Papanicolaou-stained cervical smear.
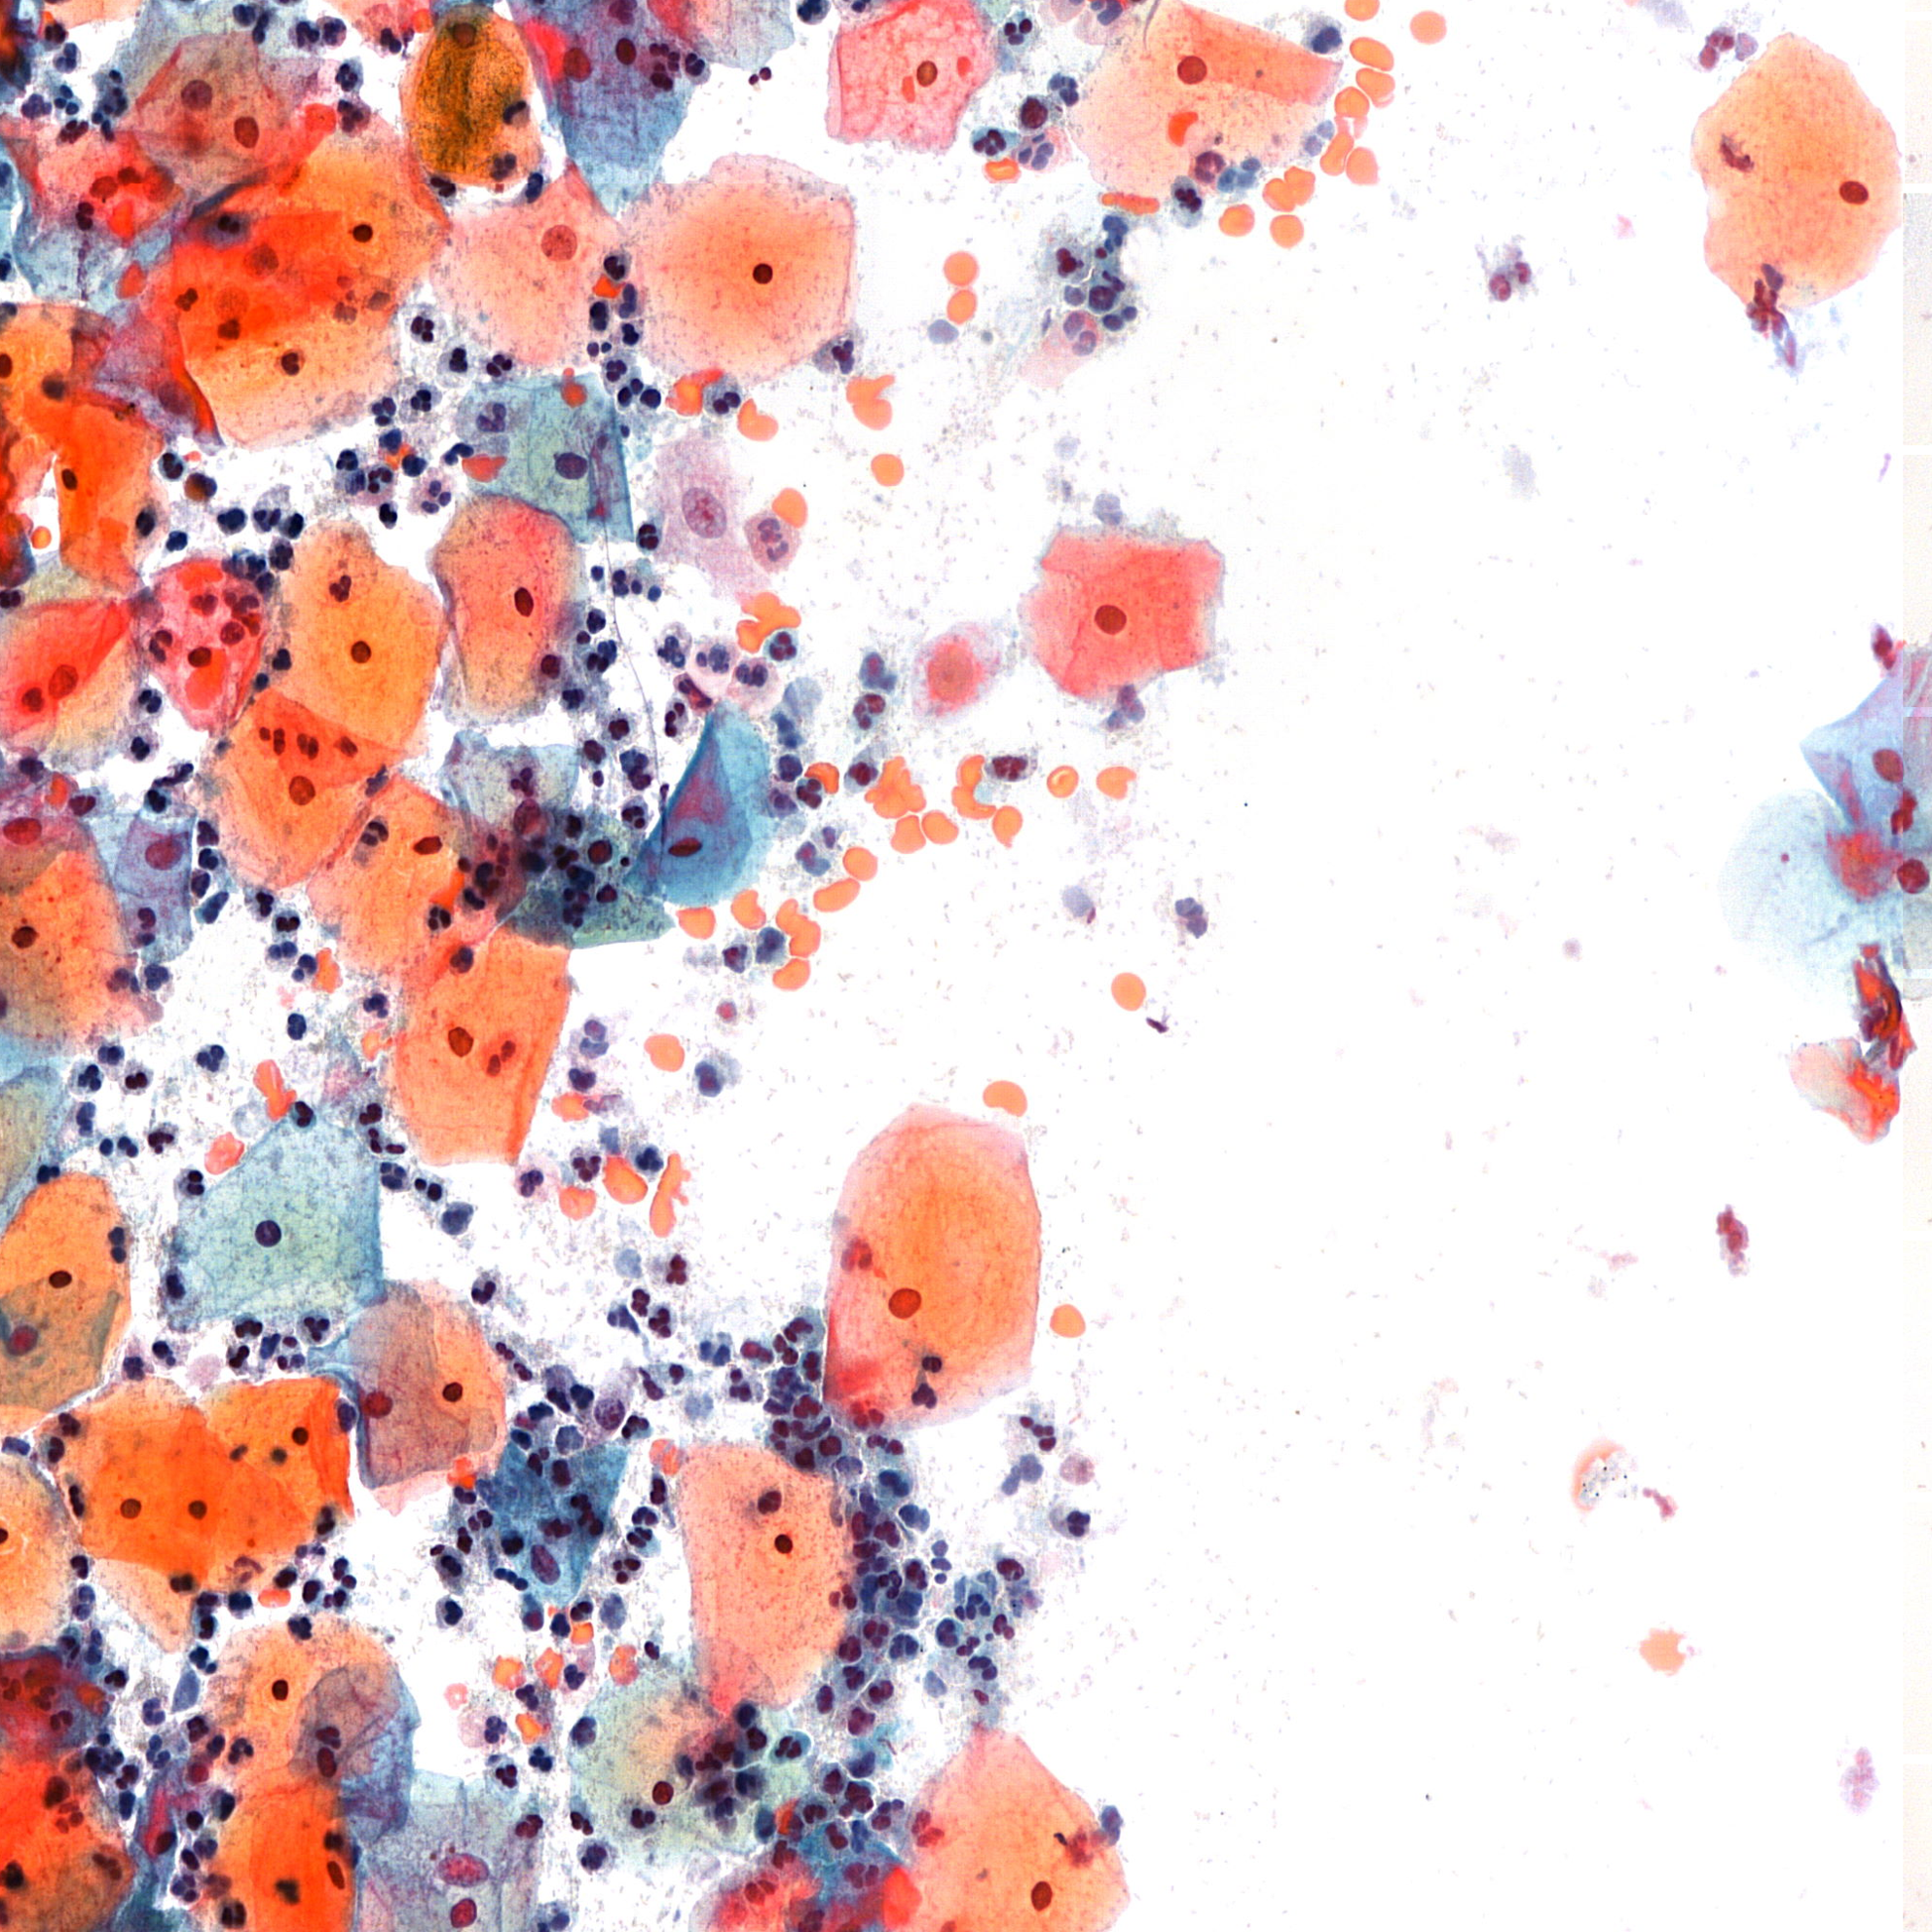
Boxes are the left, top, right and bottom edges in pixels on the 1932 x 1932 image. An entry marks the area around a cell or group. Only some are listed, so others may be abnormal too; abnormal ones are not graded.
No epithelial abnormality (NILM): left=447, top=0, right=786, bottom=274; left=85, top=1029, right=472, bottom=1404